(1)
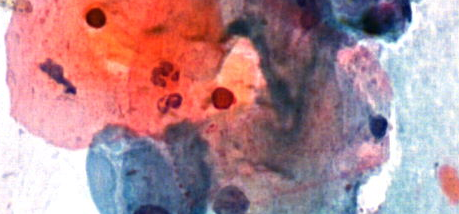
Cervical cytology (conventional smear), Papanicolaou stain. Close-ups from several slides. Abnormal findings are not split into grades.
Classified as normal, NILM.
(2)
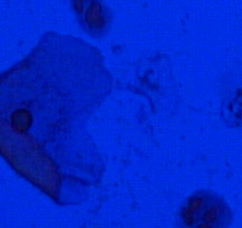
Classified as not interpretable.
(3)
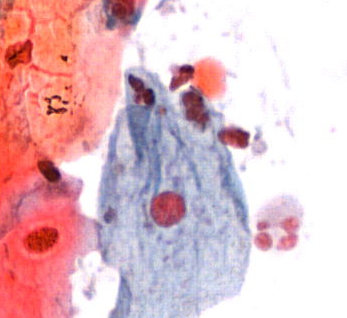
Normal, NILM.
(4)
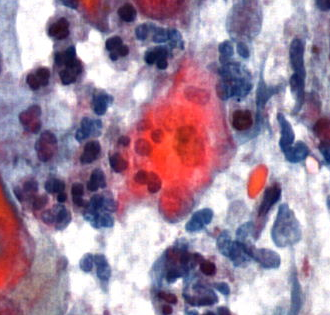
Abnormal epithelial cells.
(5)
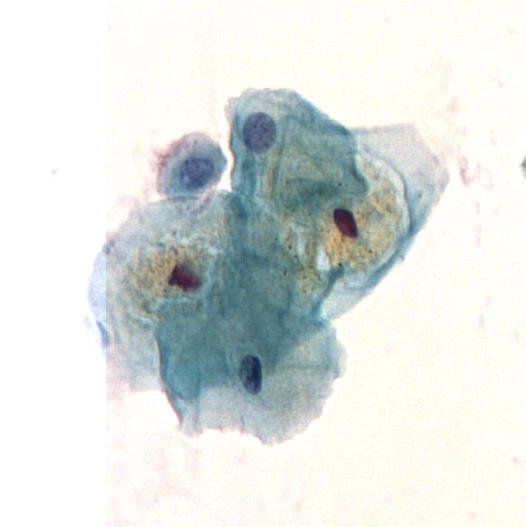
Interpretation: normal, NILM.